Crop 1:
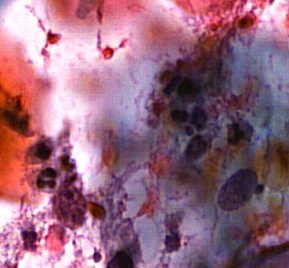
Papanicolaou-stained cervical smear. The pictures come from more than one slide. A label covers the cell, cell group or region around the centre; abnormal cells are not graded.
Read as not suitable for evaluation.
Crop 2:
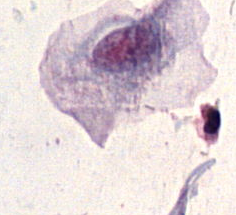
Seen here: abnormal epithelial cells.
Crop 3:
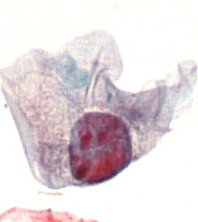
Abnormal epithelial cells.
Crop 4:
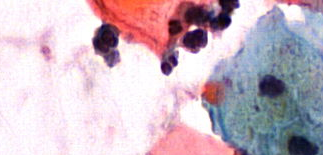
Classified as negative for intraepithelial lesion or malignancy (NILM).
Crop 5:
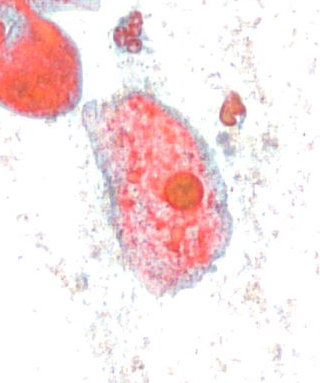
Interpretation: negative for intraepithelial lesion or malignancy (NILM).